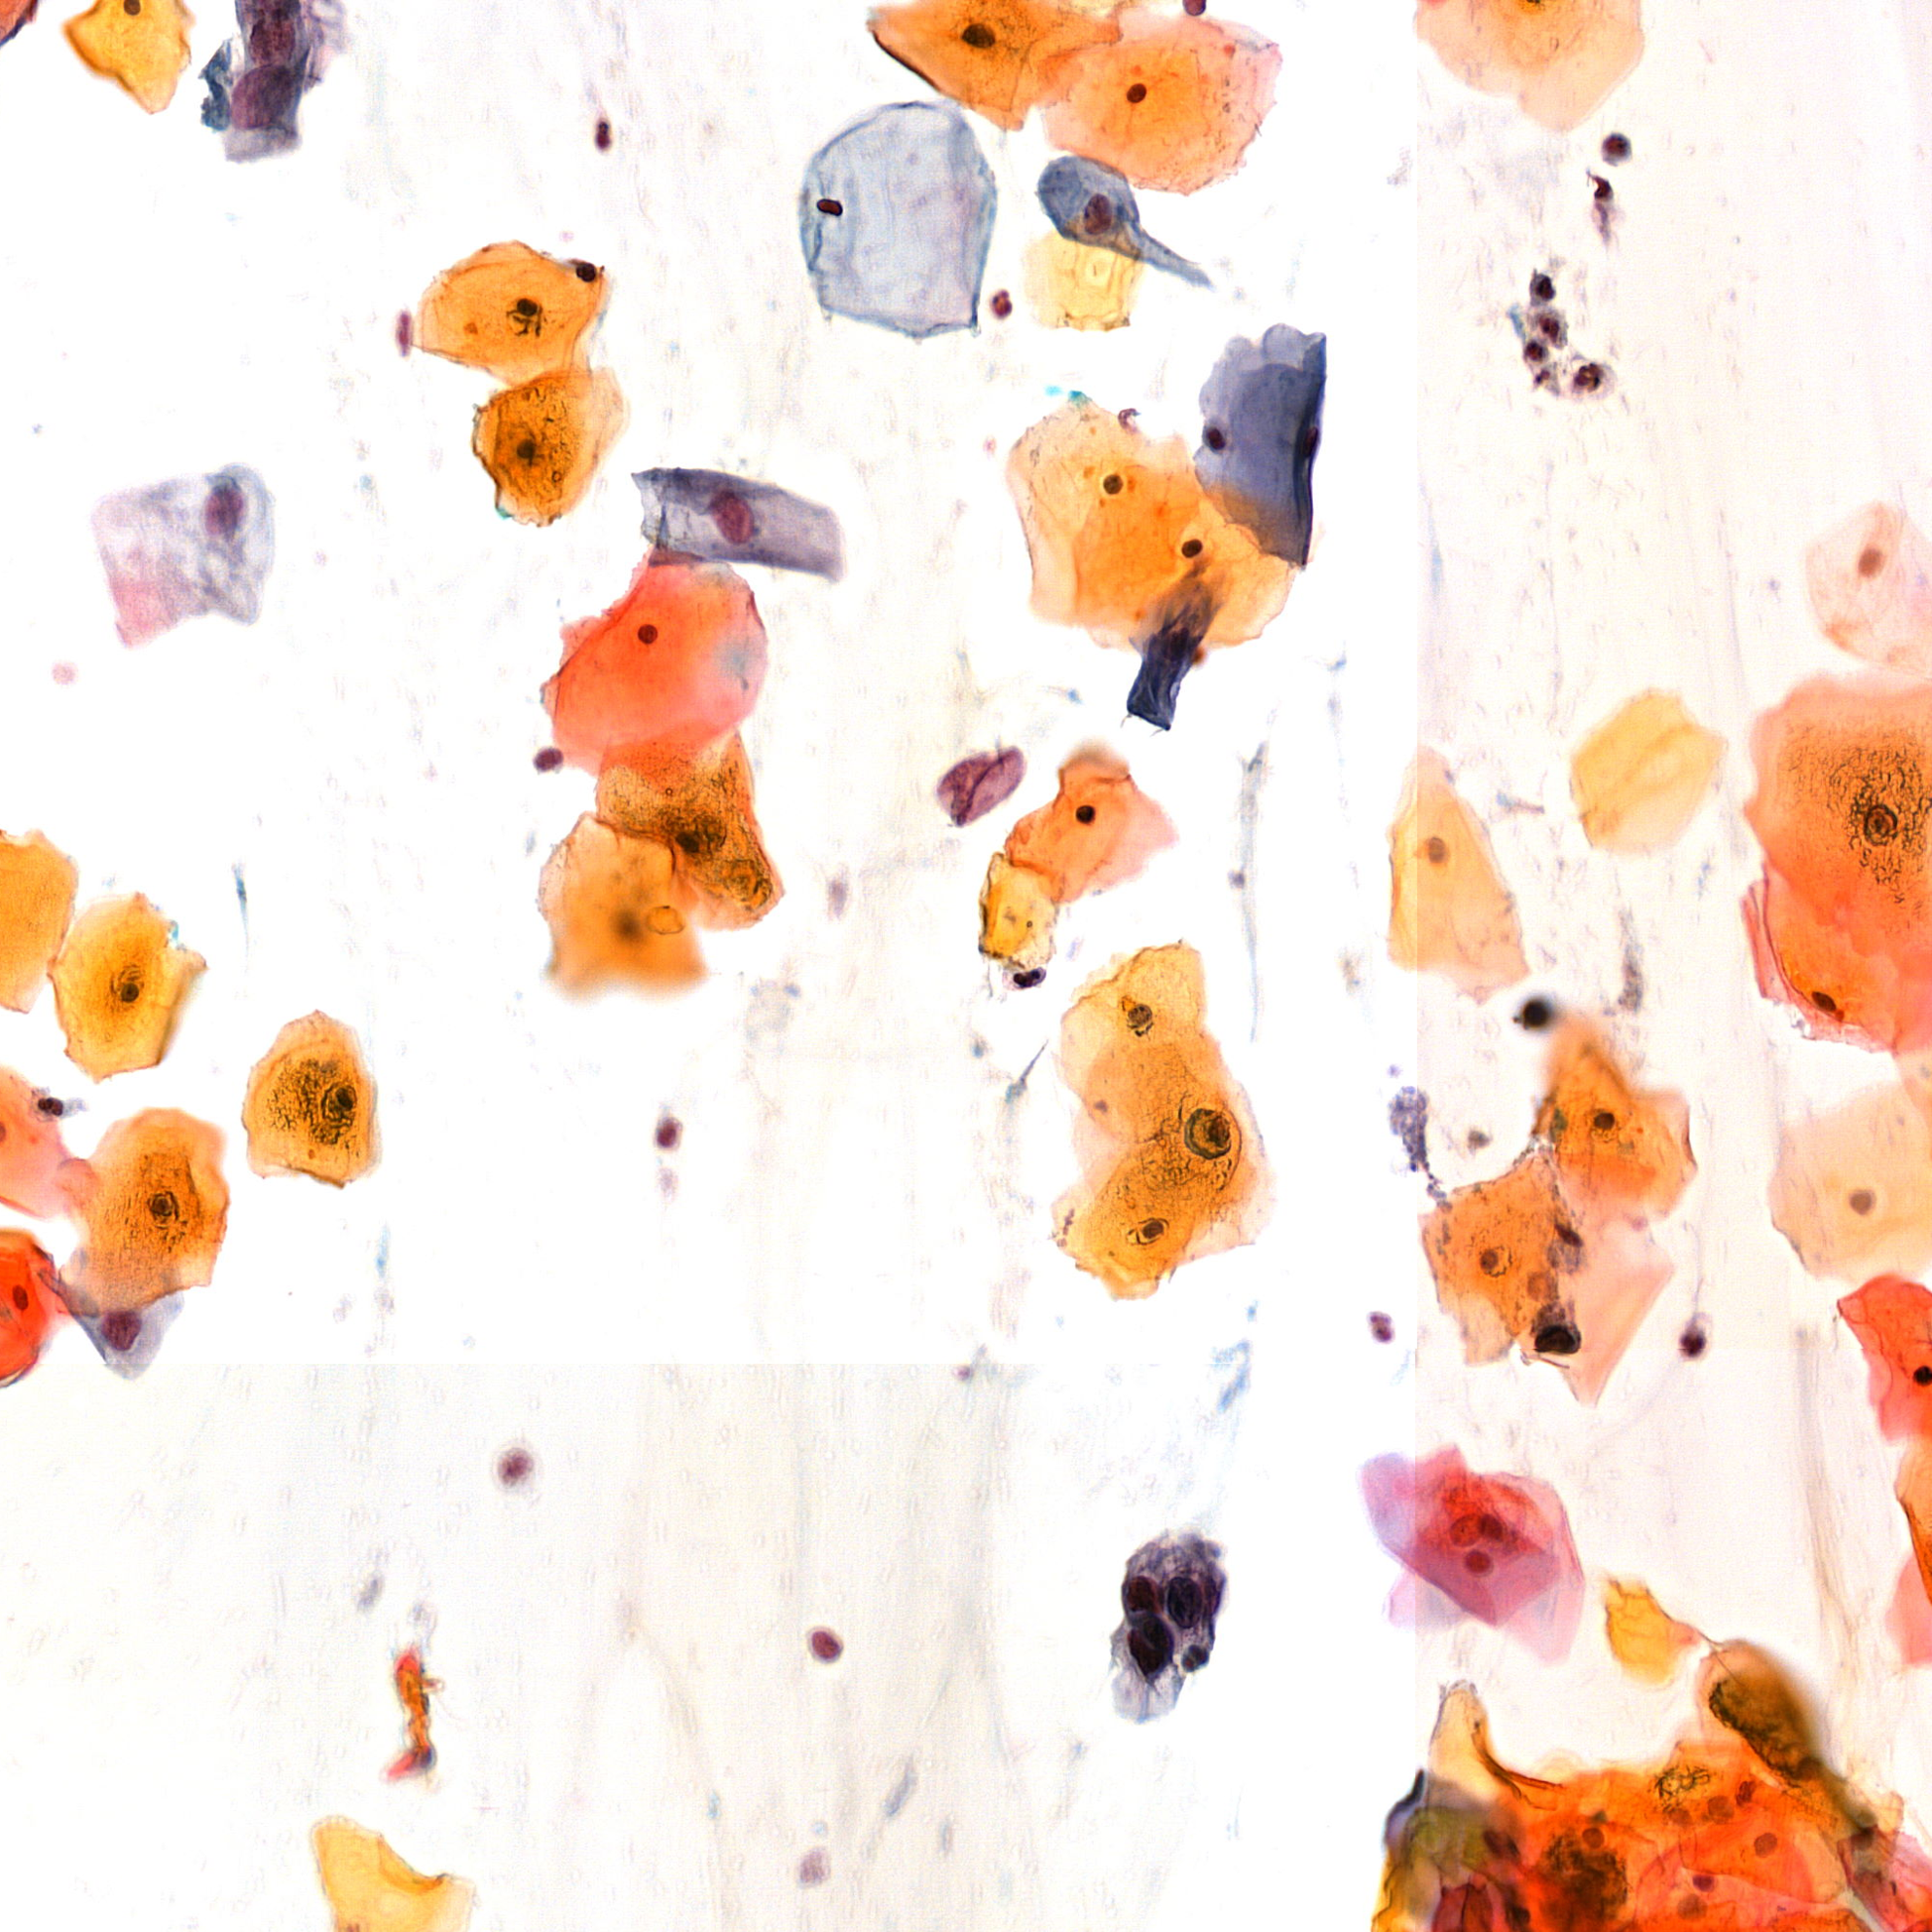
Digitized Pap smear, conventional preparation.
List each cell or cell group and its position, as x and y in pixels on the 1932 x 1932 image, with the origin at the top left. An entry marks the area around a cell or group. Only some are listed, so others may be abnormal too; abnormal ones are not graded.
Abnormal epithelial cells: x=1170, y=1623
No epithelial abnormality (NILM): x=900, y=222; x=1263, y=449; x=746, y=522; x=1479, y=1553